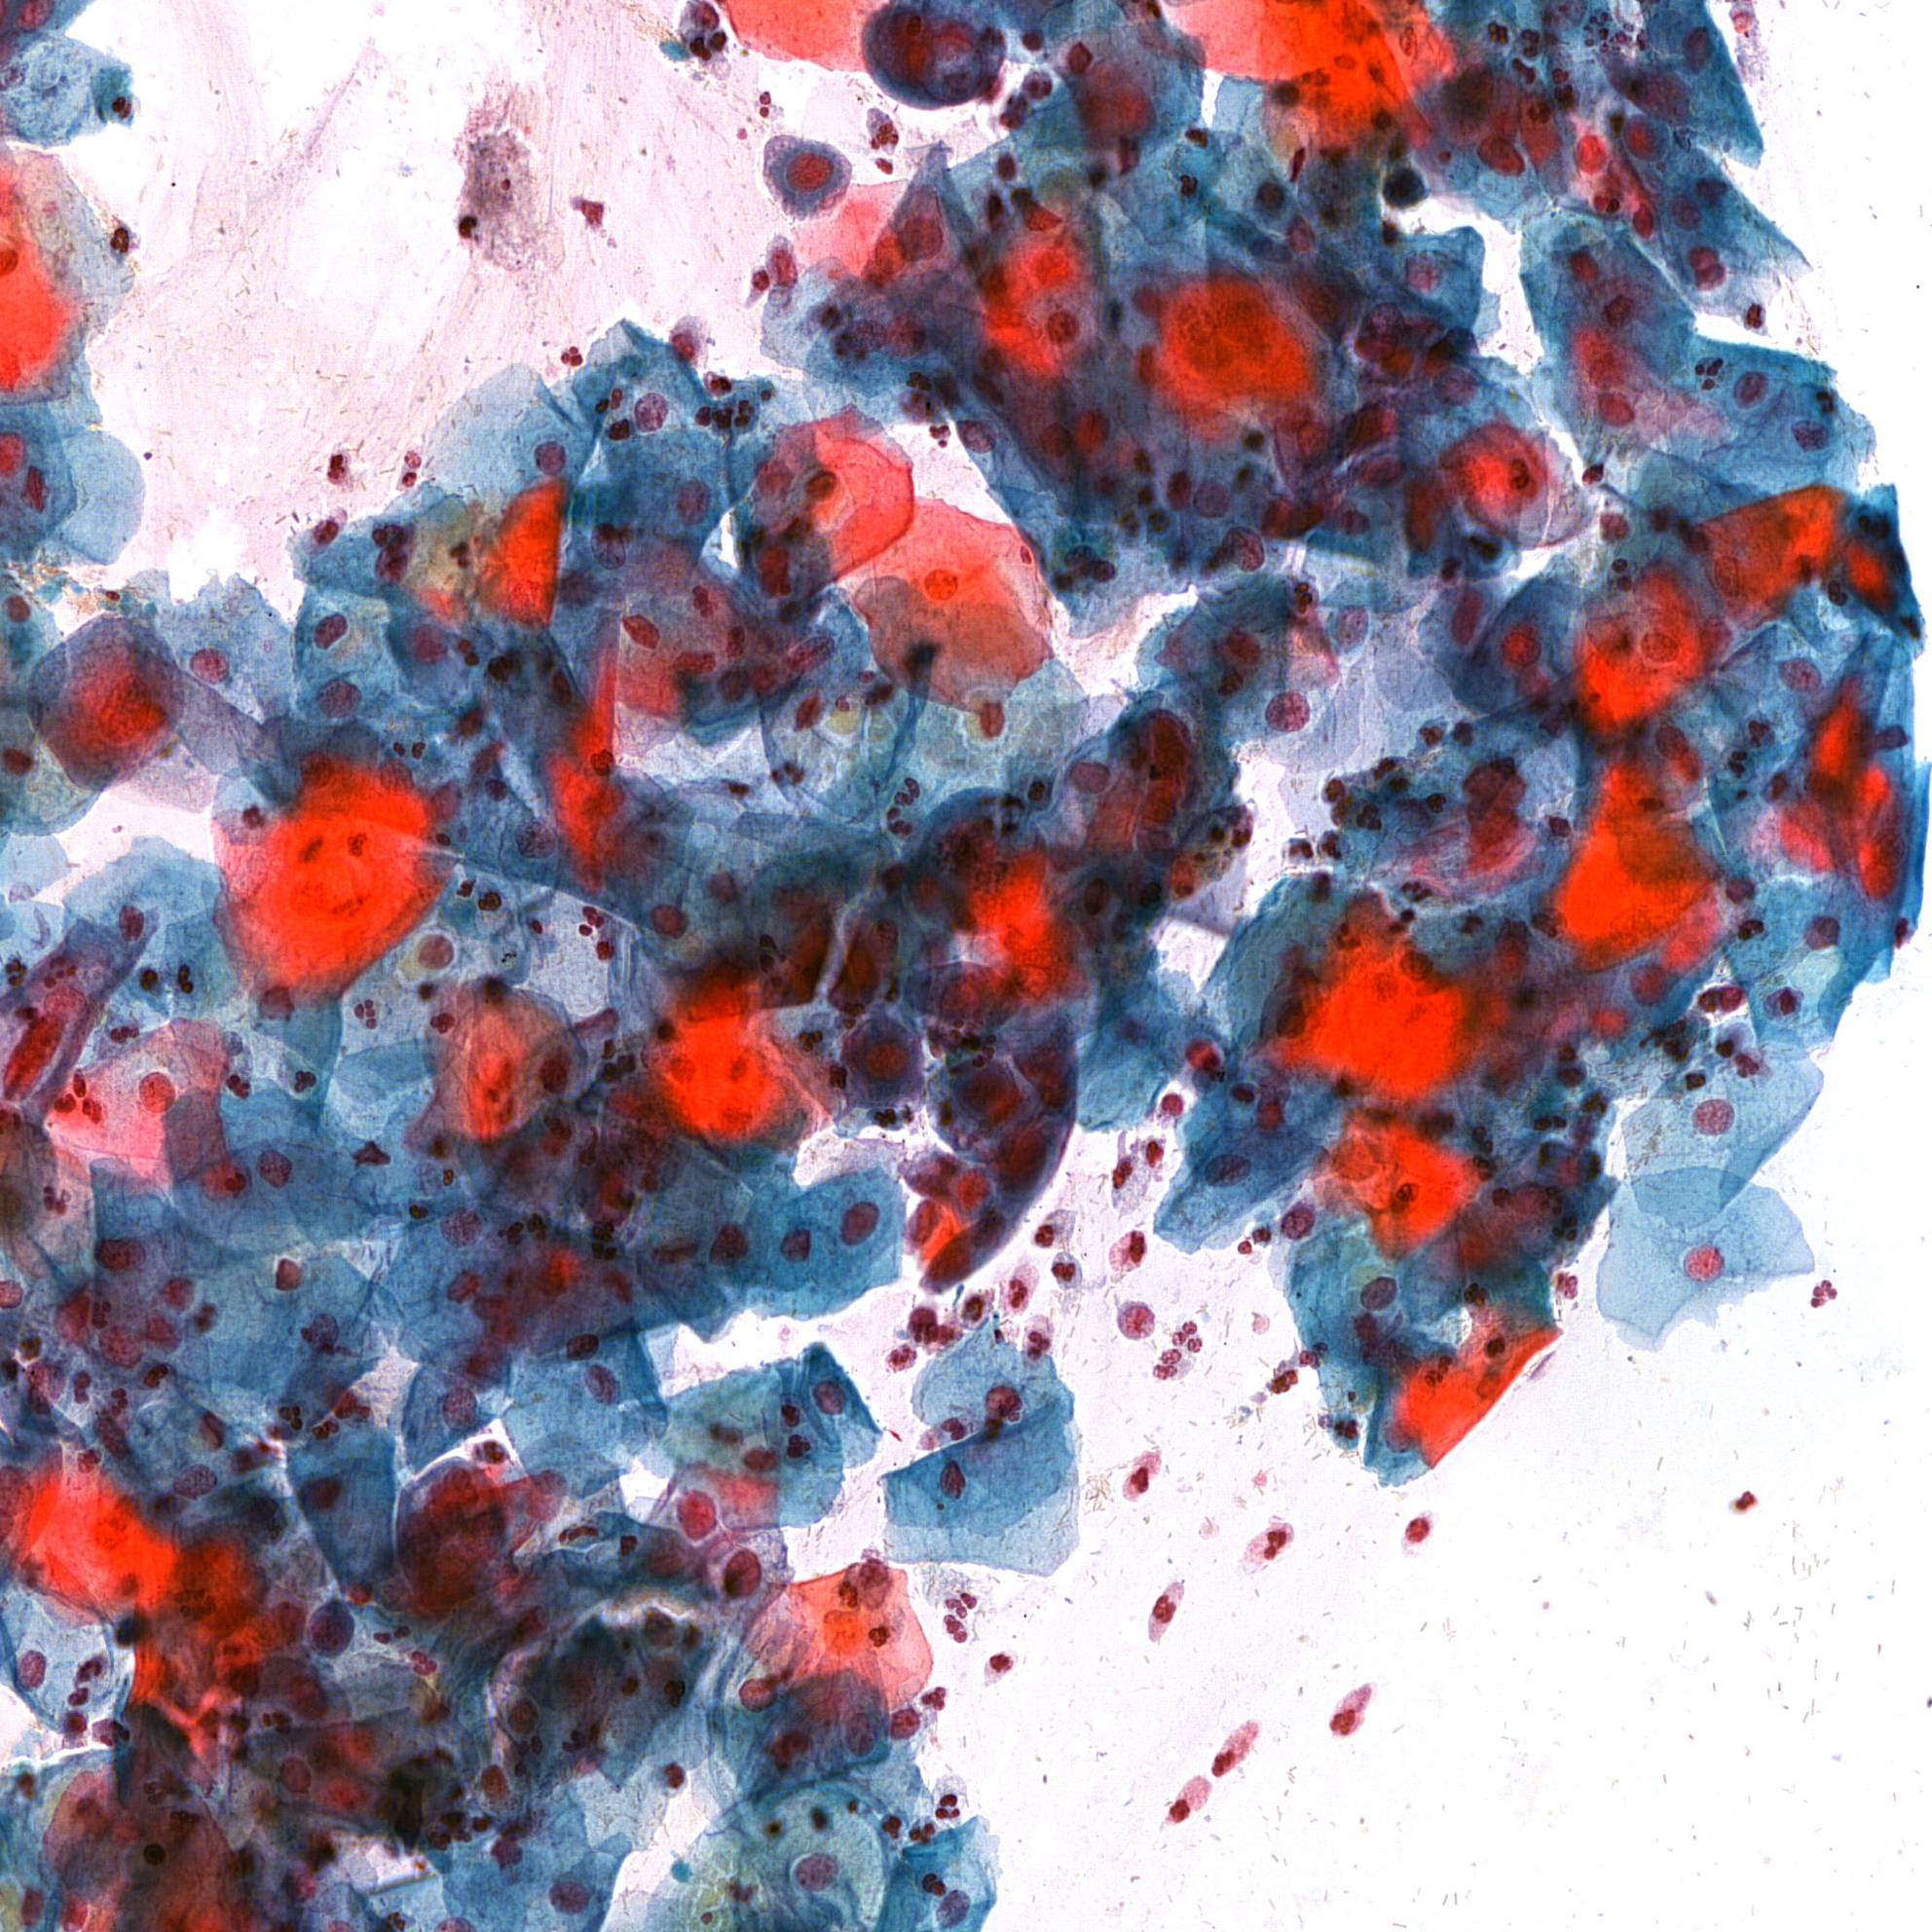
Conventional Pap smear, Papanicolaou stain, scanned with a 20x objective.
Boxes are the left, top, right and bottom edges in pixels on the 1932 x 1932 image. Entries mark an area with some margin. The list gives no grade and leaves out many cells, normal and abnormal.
- left=862, top=113, right=1191, bottom=487: normal cells (NILM)
- left=674, top=1818, right=899, bottom=1931: normal cells (NILM)